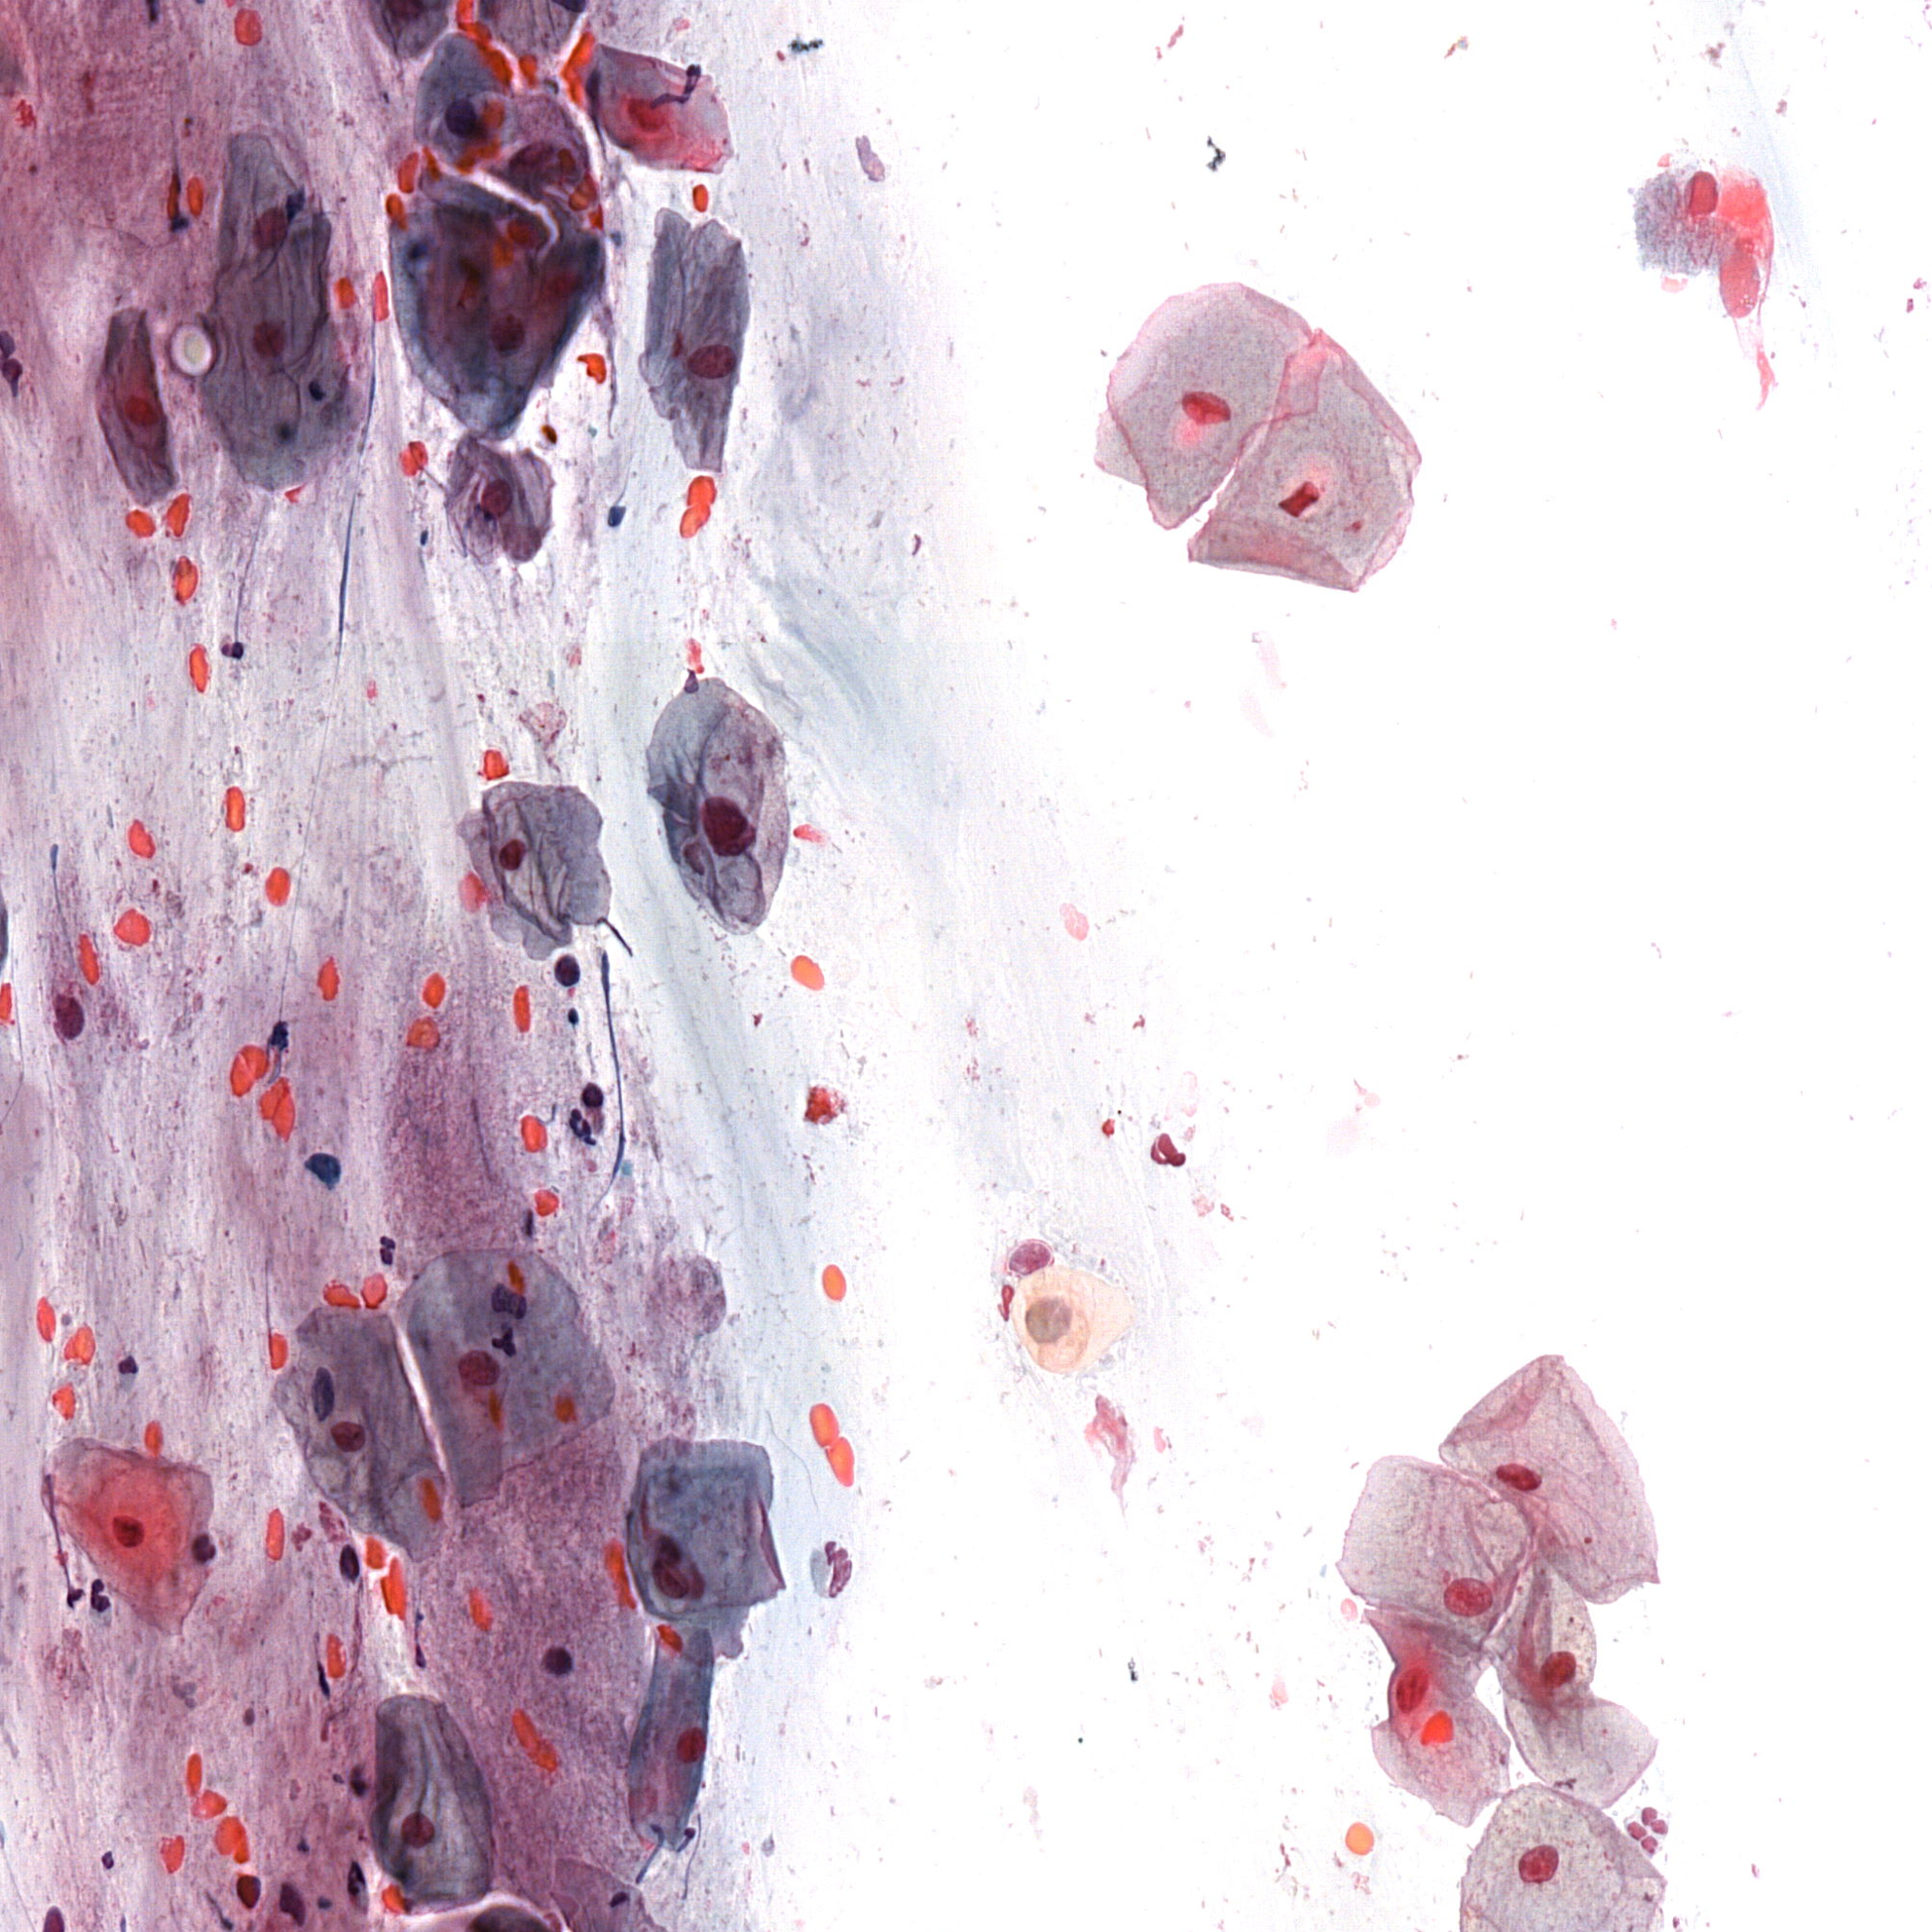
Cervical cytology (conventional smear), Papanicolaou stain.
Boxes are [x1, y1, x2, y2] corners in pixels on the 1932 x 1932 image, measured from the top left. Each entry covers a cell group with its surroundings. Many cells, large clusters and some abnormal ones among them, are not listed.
Abnormal cells (epithelial cell abnormality): [554, 594, 879, 1018]
Negative for intraepithelial lesion or malignancy (NILM): [203, 1226, 485, 1567]